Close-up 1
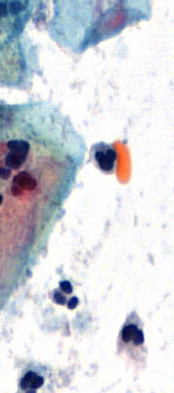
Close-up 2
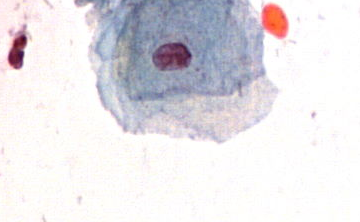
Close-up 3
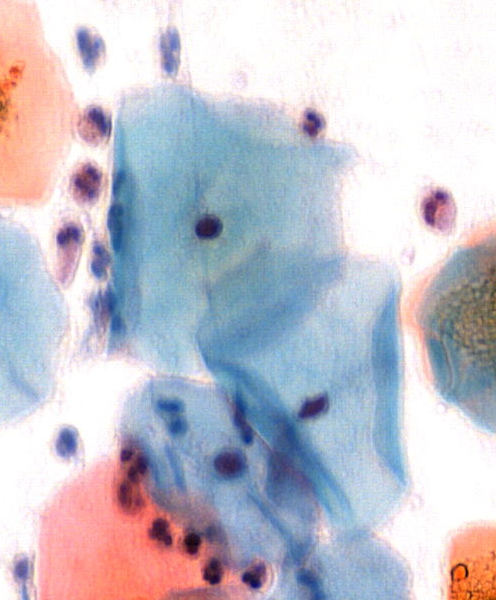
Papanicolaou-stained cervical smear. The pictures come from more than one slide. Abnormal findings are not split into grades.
Close-up 1: not suitable for evaluation
Close-up 2: negative for intraepithelial lesion or malignancy (NILM)
Close-up 3: negative for intraepithelial lesion or malignancy (NILM)